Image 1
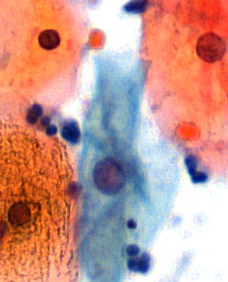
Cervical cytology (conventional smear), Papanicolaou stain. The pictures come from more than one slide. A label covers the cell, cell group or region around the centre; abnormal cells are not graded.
Seen here: not interpretable.
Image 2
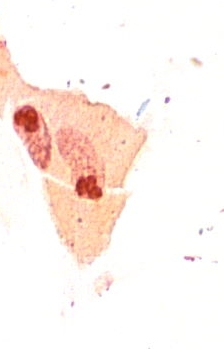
Not interpretable.
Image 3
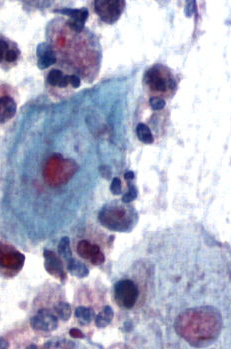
Not interpretable.
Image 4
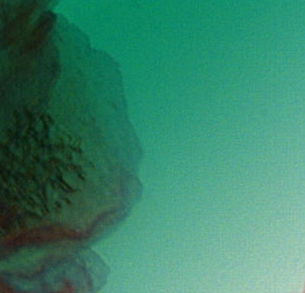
Interpretation: not interpretable.
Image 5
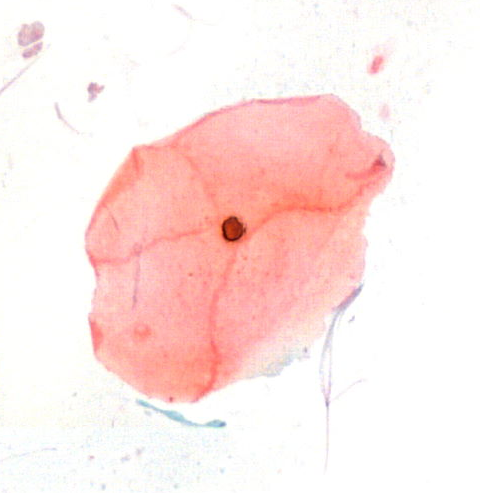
Normal, NILM.